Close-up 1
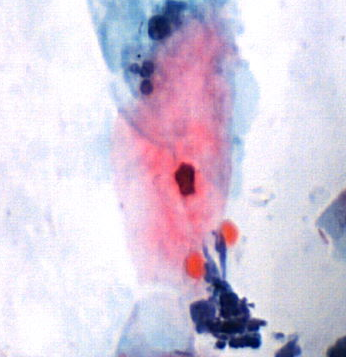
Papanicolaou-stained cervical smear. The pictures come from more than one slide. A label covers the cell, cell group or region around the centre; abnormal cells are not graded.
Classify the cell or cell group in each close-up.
Interpretation: normal, NILM.
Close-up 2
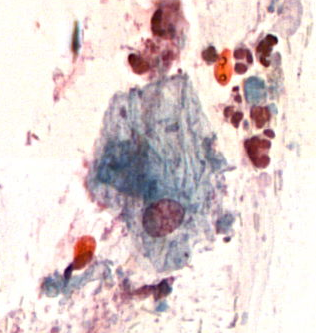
Seen here: normal, NILM.
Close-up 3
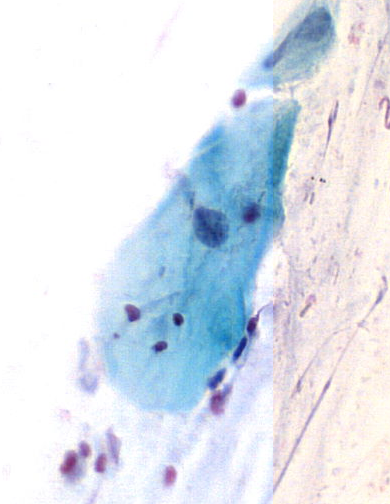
Interpretation: normal, NILM.
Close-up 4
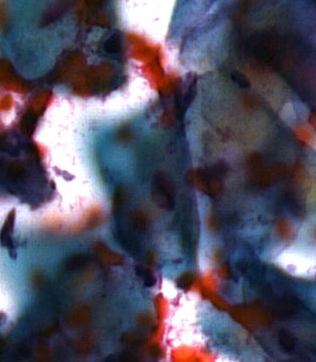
Classified as normal, NILM.
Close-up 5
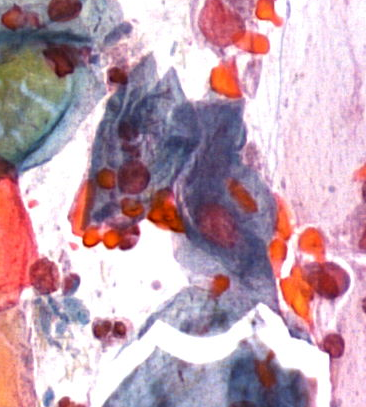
Seen here: unsuitable for assessment.
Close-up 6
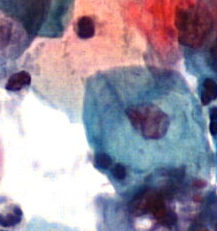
Classified as normal, NILM.
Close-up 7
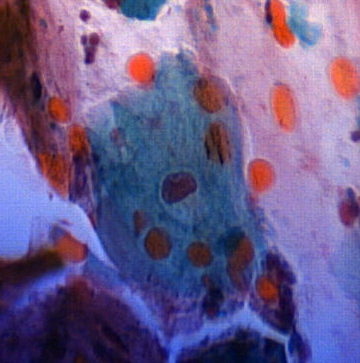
Read as normal, NILM.
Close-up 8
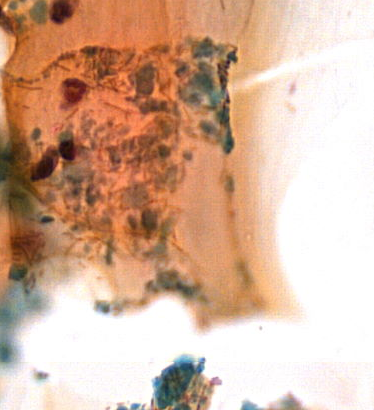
Seen here: unsuitable for assessment.